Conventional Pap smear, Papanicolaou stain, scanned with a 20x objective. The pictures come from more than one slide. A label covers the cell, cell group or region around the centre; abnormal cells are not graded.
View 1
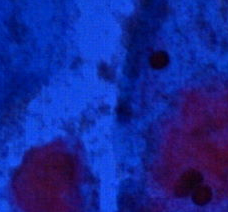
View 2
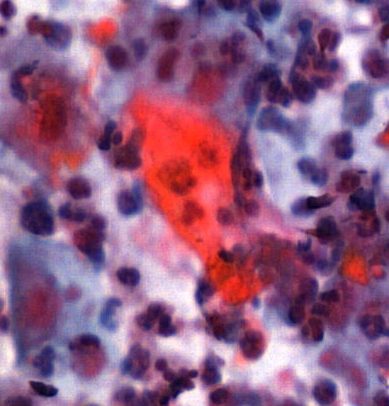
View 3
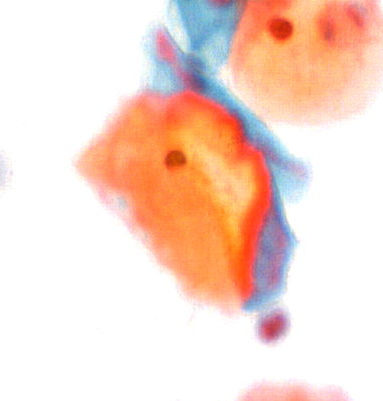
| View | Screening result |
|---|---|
| 1 | unsuitable for assessment |
| 2 | unsuitable for assessment |
| 3 | no epithelial abnormality (NILM) |